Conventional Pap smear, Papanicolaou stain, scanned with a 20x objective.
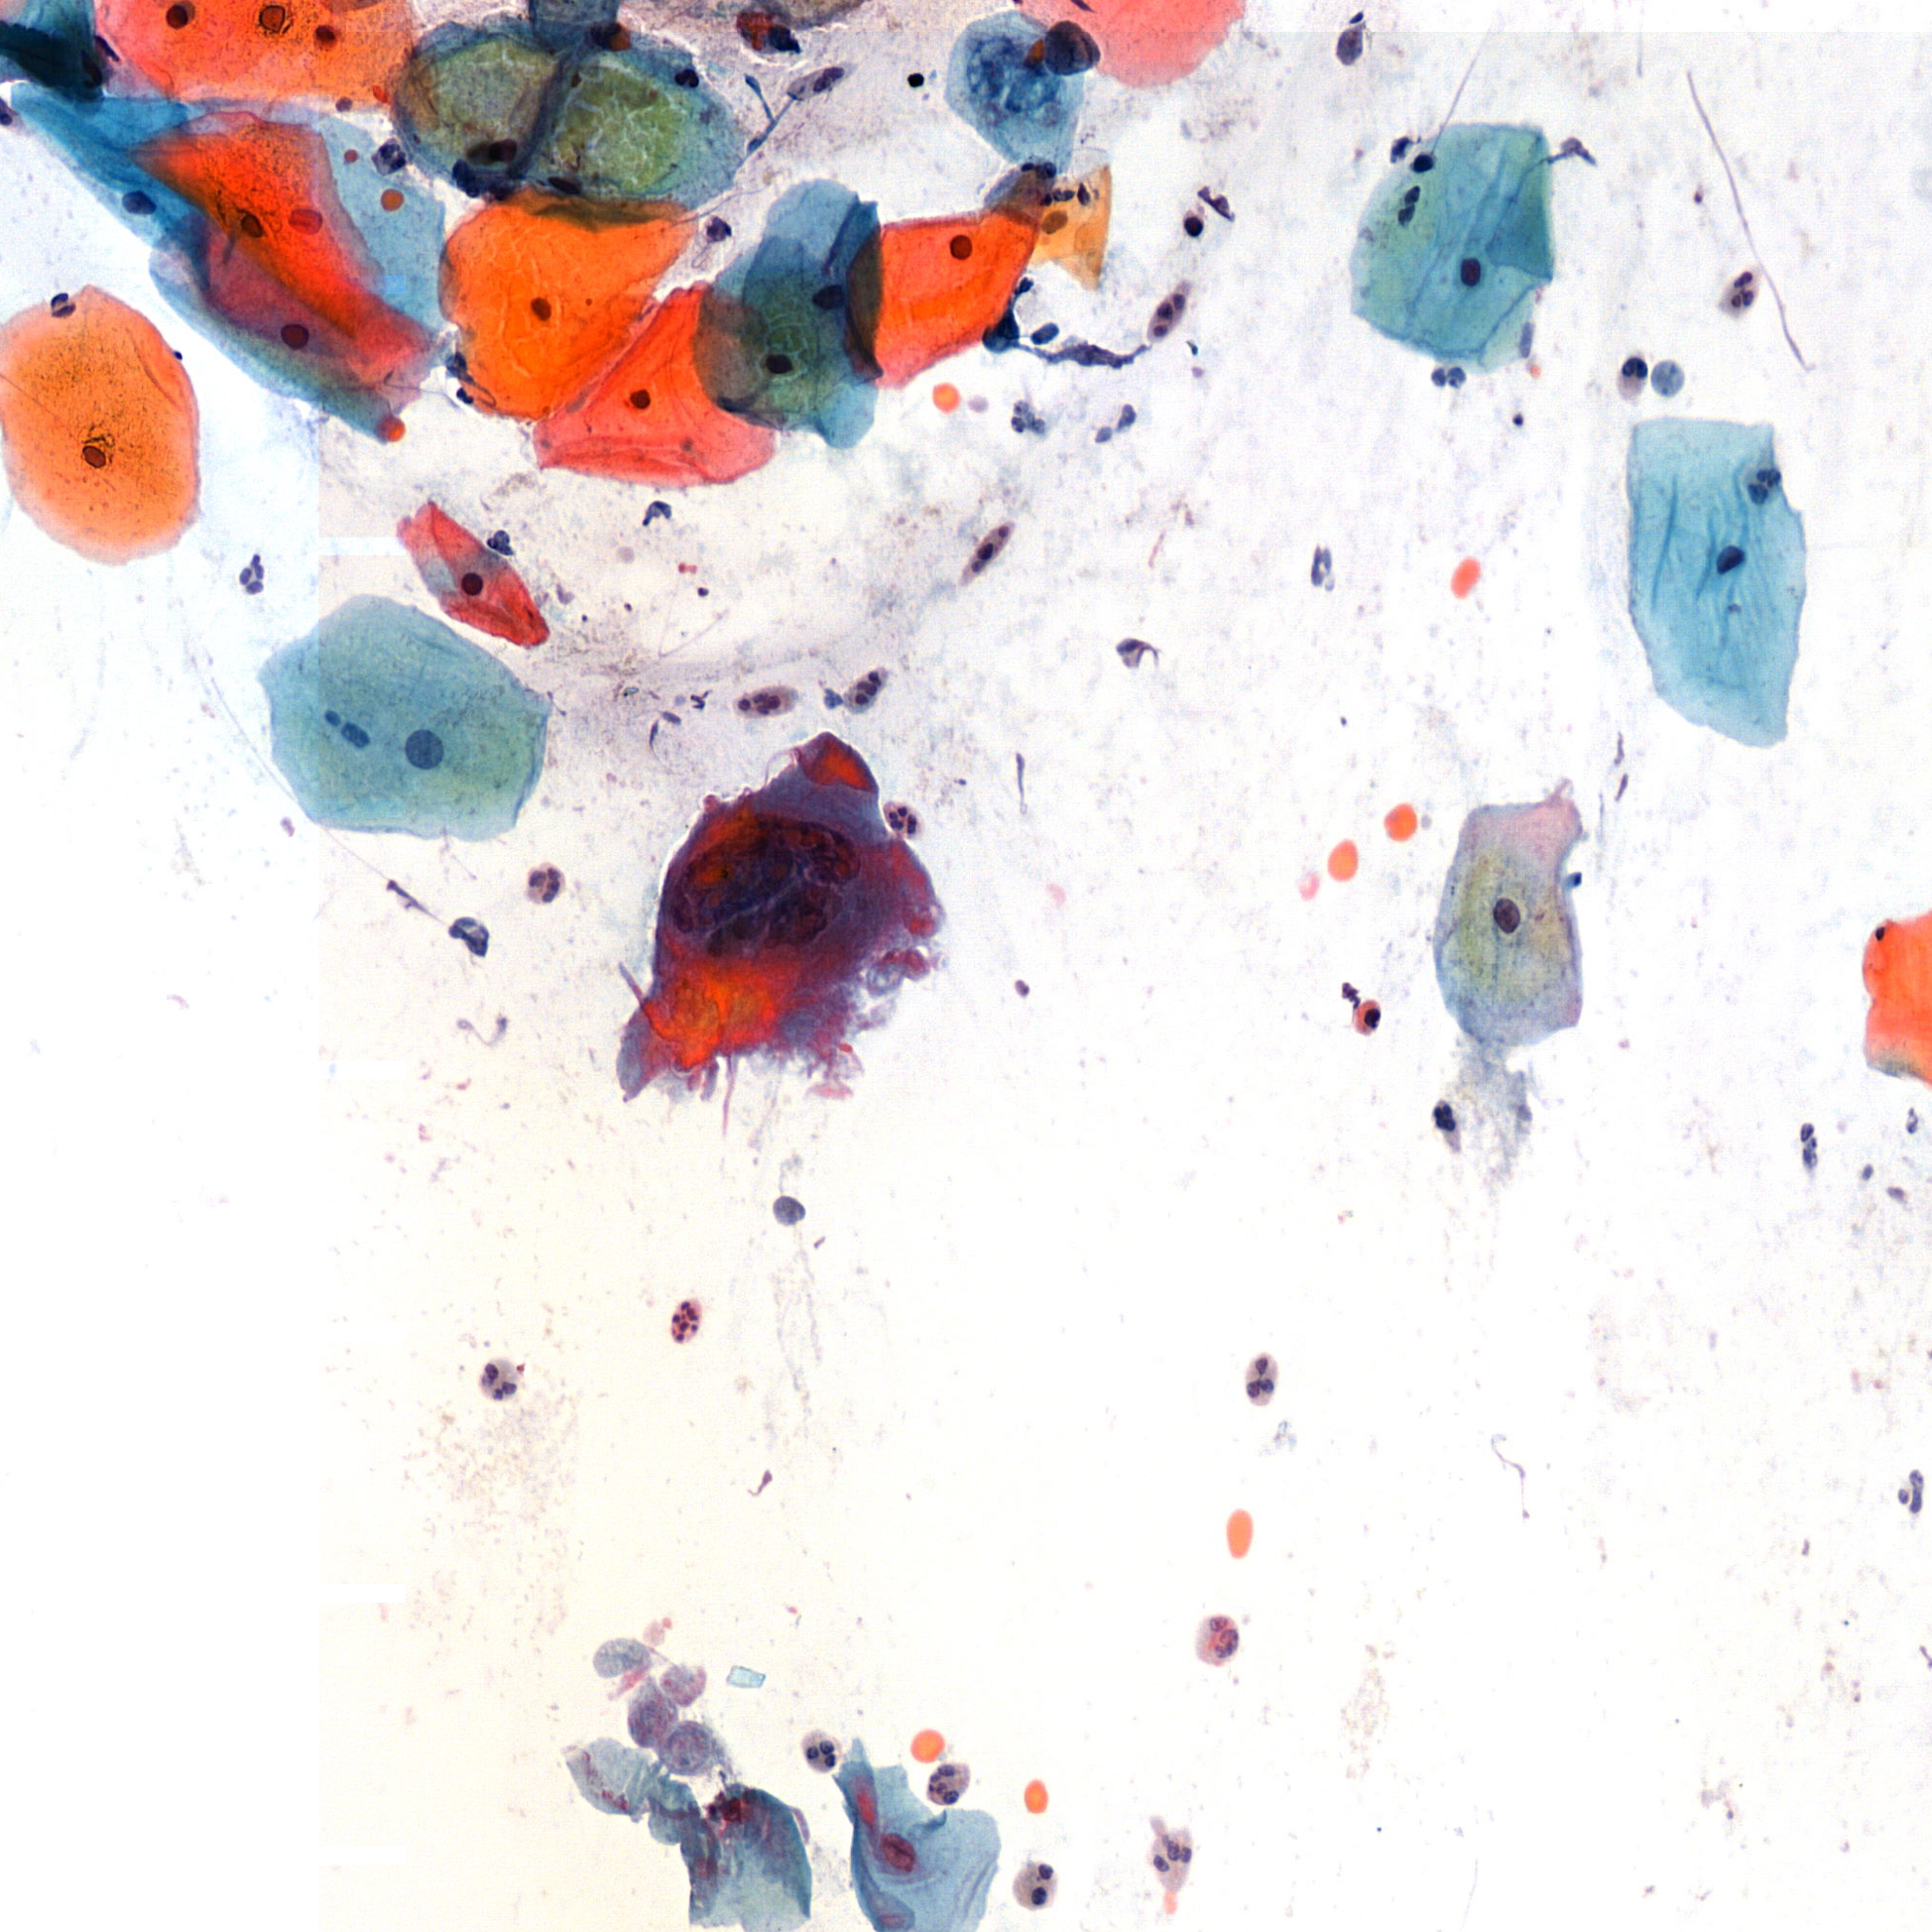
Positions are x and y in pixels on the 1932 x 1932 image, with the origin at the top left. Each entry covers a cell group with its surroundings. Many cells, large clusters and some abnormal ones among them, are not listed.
- x=331, y=52: not interpretable
- x=94, y=110: normal cells (NILM)
- x=1450, y=249: normal cells (NILM)
- x=310, y=276: normal cells (NILM)
- x=139, y=431: normal cells (NILM)
- x=1717, y=579: normal cells (NILM)
- x=506, y=610: normal cells (NILM)
- x=403, y=717: normal cells (NILM)
- x=1510, y=968: normal cells (NILM)
- x=1896, y=1004: not interpretable
- x=724, y=1005: epithelial cell abnormality
- x=923, y=1839: normal cells (NILM)